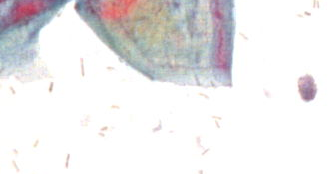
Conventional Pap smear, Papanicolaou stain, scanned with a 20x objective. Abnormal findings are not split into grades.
Screening result: not suitable for evaluation